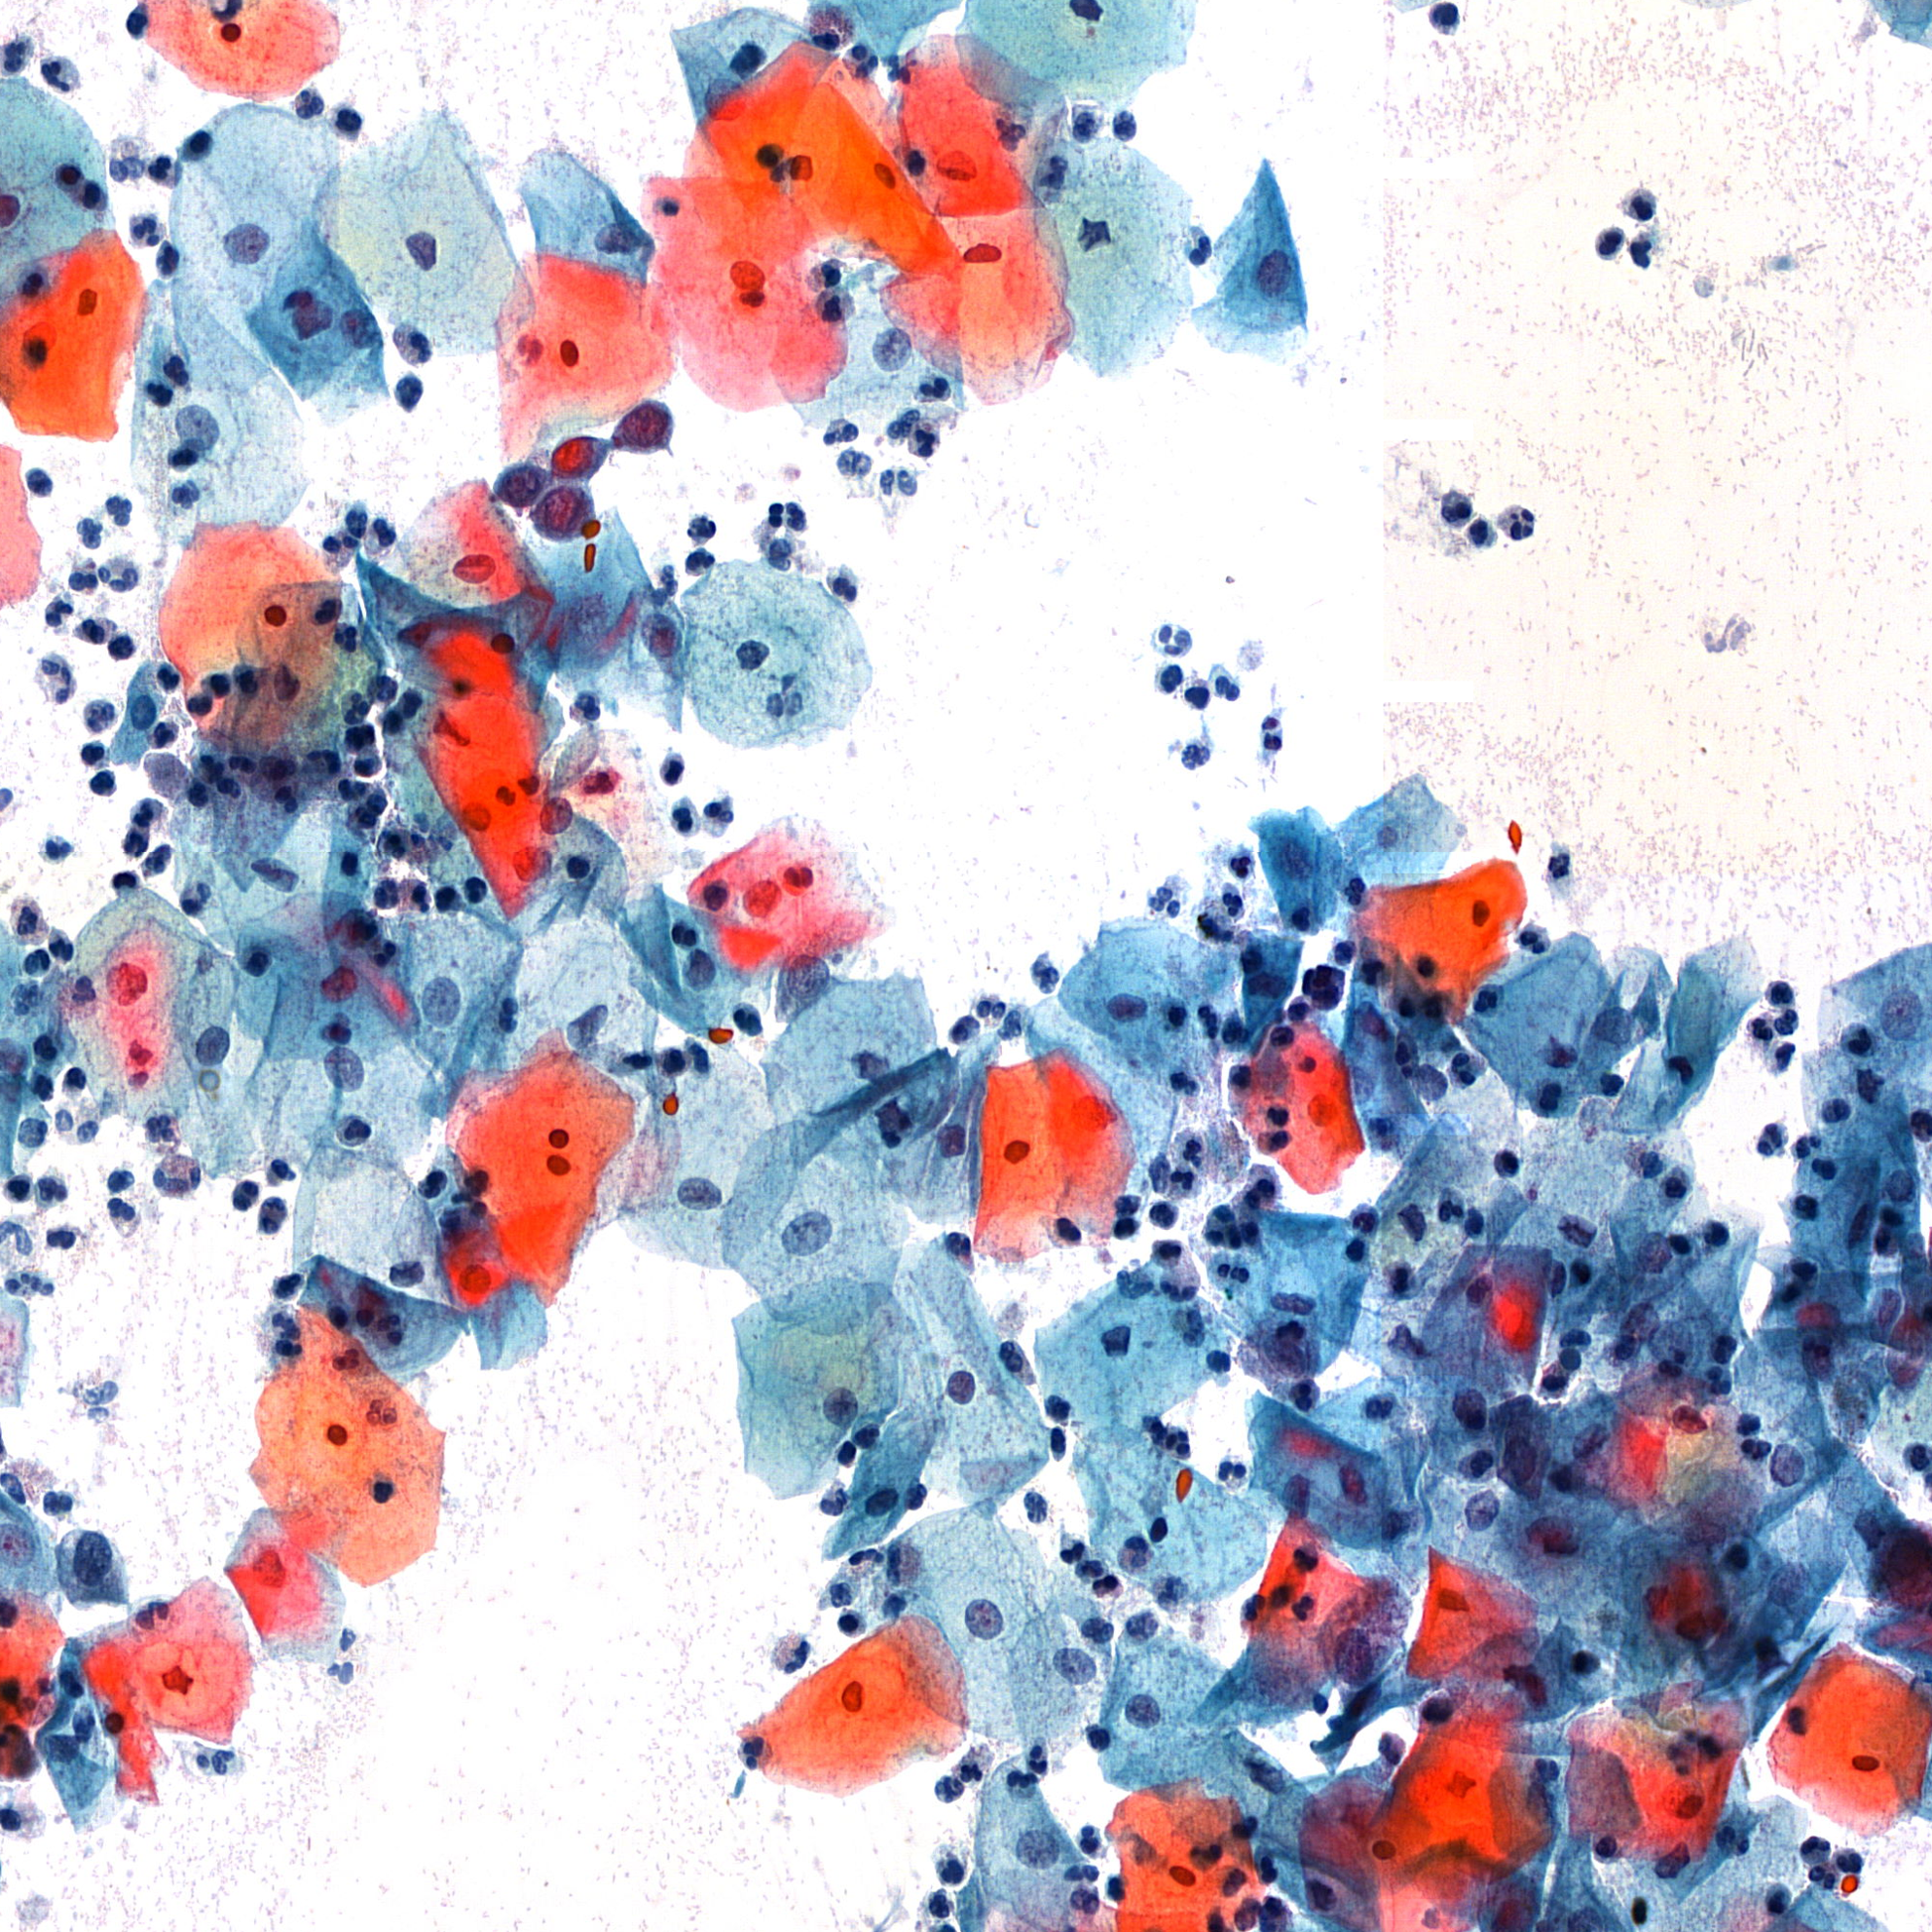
Digitized Pap smear, conventional preparation.
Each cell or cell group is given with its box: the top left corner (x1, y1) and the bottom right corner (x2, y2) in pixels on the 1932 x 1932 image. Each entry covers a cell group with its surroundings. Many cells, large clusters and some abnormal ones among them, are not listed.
- x1=0, y1=0, x2=248, y2=537: normal, NILM
- x1=1708, y1=869, x2=1932, y2=1431: normal, NILM
- x1=173, y1=1185, x2=541, y2=1672: normal, NILM
- x1=860, y1=1687, x2=1156, y2=1932: normal, NILM